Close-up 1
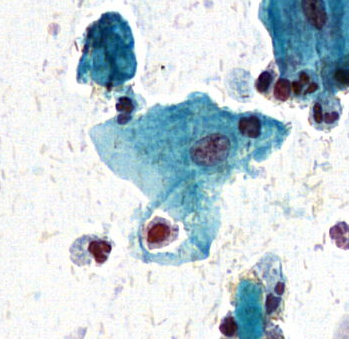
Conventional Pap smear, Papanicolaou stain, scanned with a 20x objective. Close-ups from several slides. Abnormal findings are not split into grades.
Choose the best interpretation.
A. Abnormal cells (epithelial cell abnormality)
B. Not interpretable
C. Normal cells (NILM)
C. Normal cells (NILM)
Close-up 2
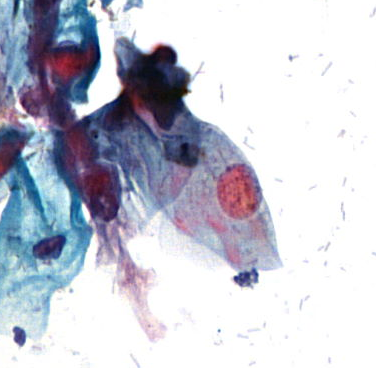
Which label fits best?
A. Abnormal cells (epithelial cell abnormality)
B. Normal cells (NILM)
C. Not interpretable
A. Abnormal cells (epithelial cell abnormality)
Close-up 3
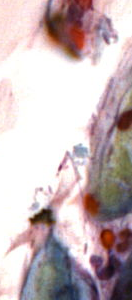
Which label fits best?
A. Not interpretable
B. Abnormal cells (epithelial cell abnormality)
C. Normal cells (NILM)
A. Not interpretable